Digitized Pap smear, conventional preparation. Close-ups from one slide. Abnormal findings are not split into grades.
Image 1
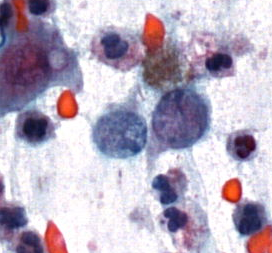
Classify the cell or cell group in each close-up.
Seen here: abnormal cells (epithelial cell abnormality).
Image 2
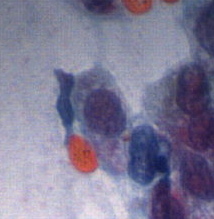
Read as normal, NILM.
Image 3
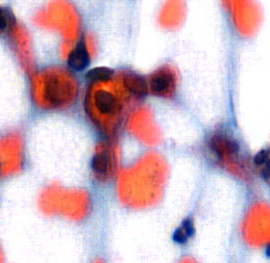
Classified as abnormal cells (epithelial cell abnormality).
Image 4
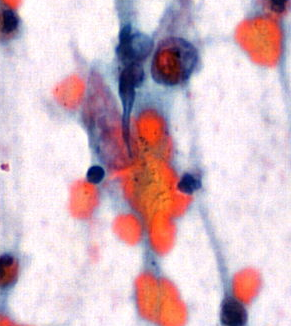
Read as abnormal cells (epithelial cell abnormality).
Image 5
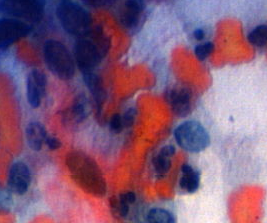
Abnormal cells (epithelial cell abnormality).